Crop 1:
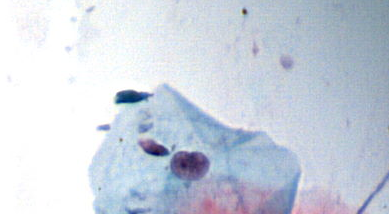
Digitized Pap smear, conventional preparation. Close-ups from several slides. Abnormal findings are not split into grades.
Screening result: normal, NILM
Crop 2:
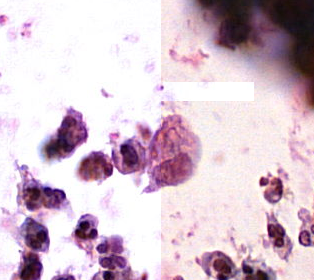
Screening result: not interpretable
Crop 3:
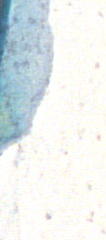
Screening result: not interpretable
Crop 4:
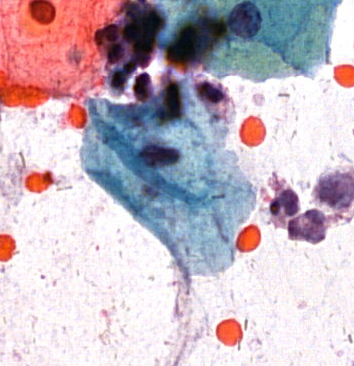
Screening result: normal, NILM